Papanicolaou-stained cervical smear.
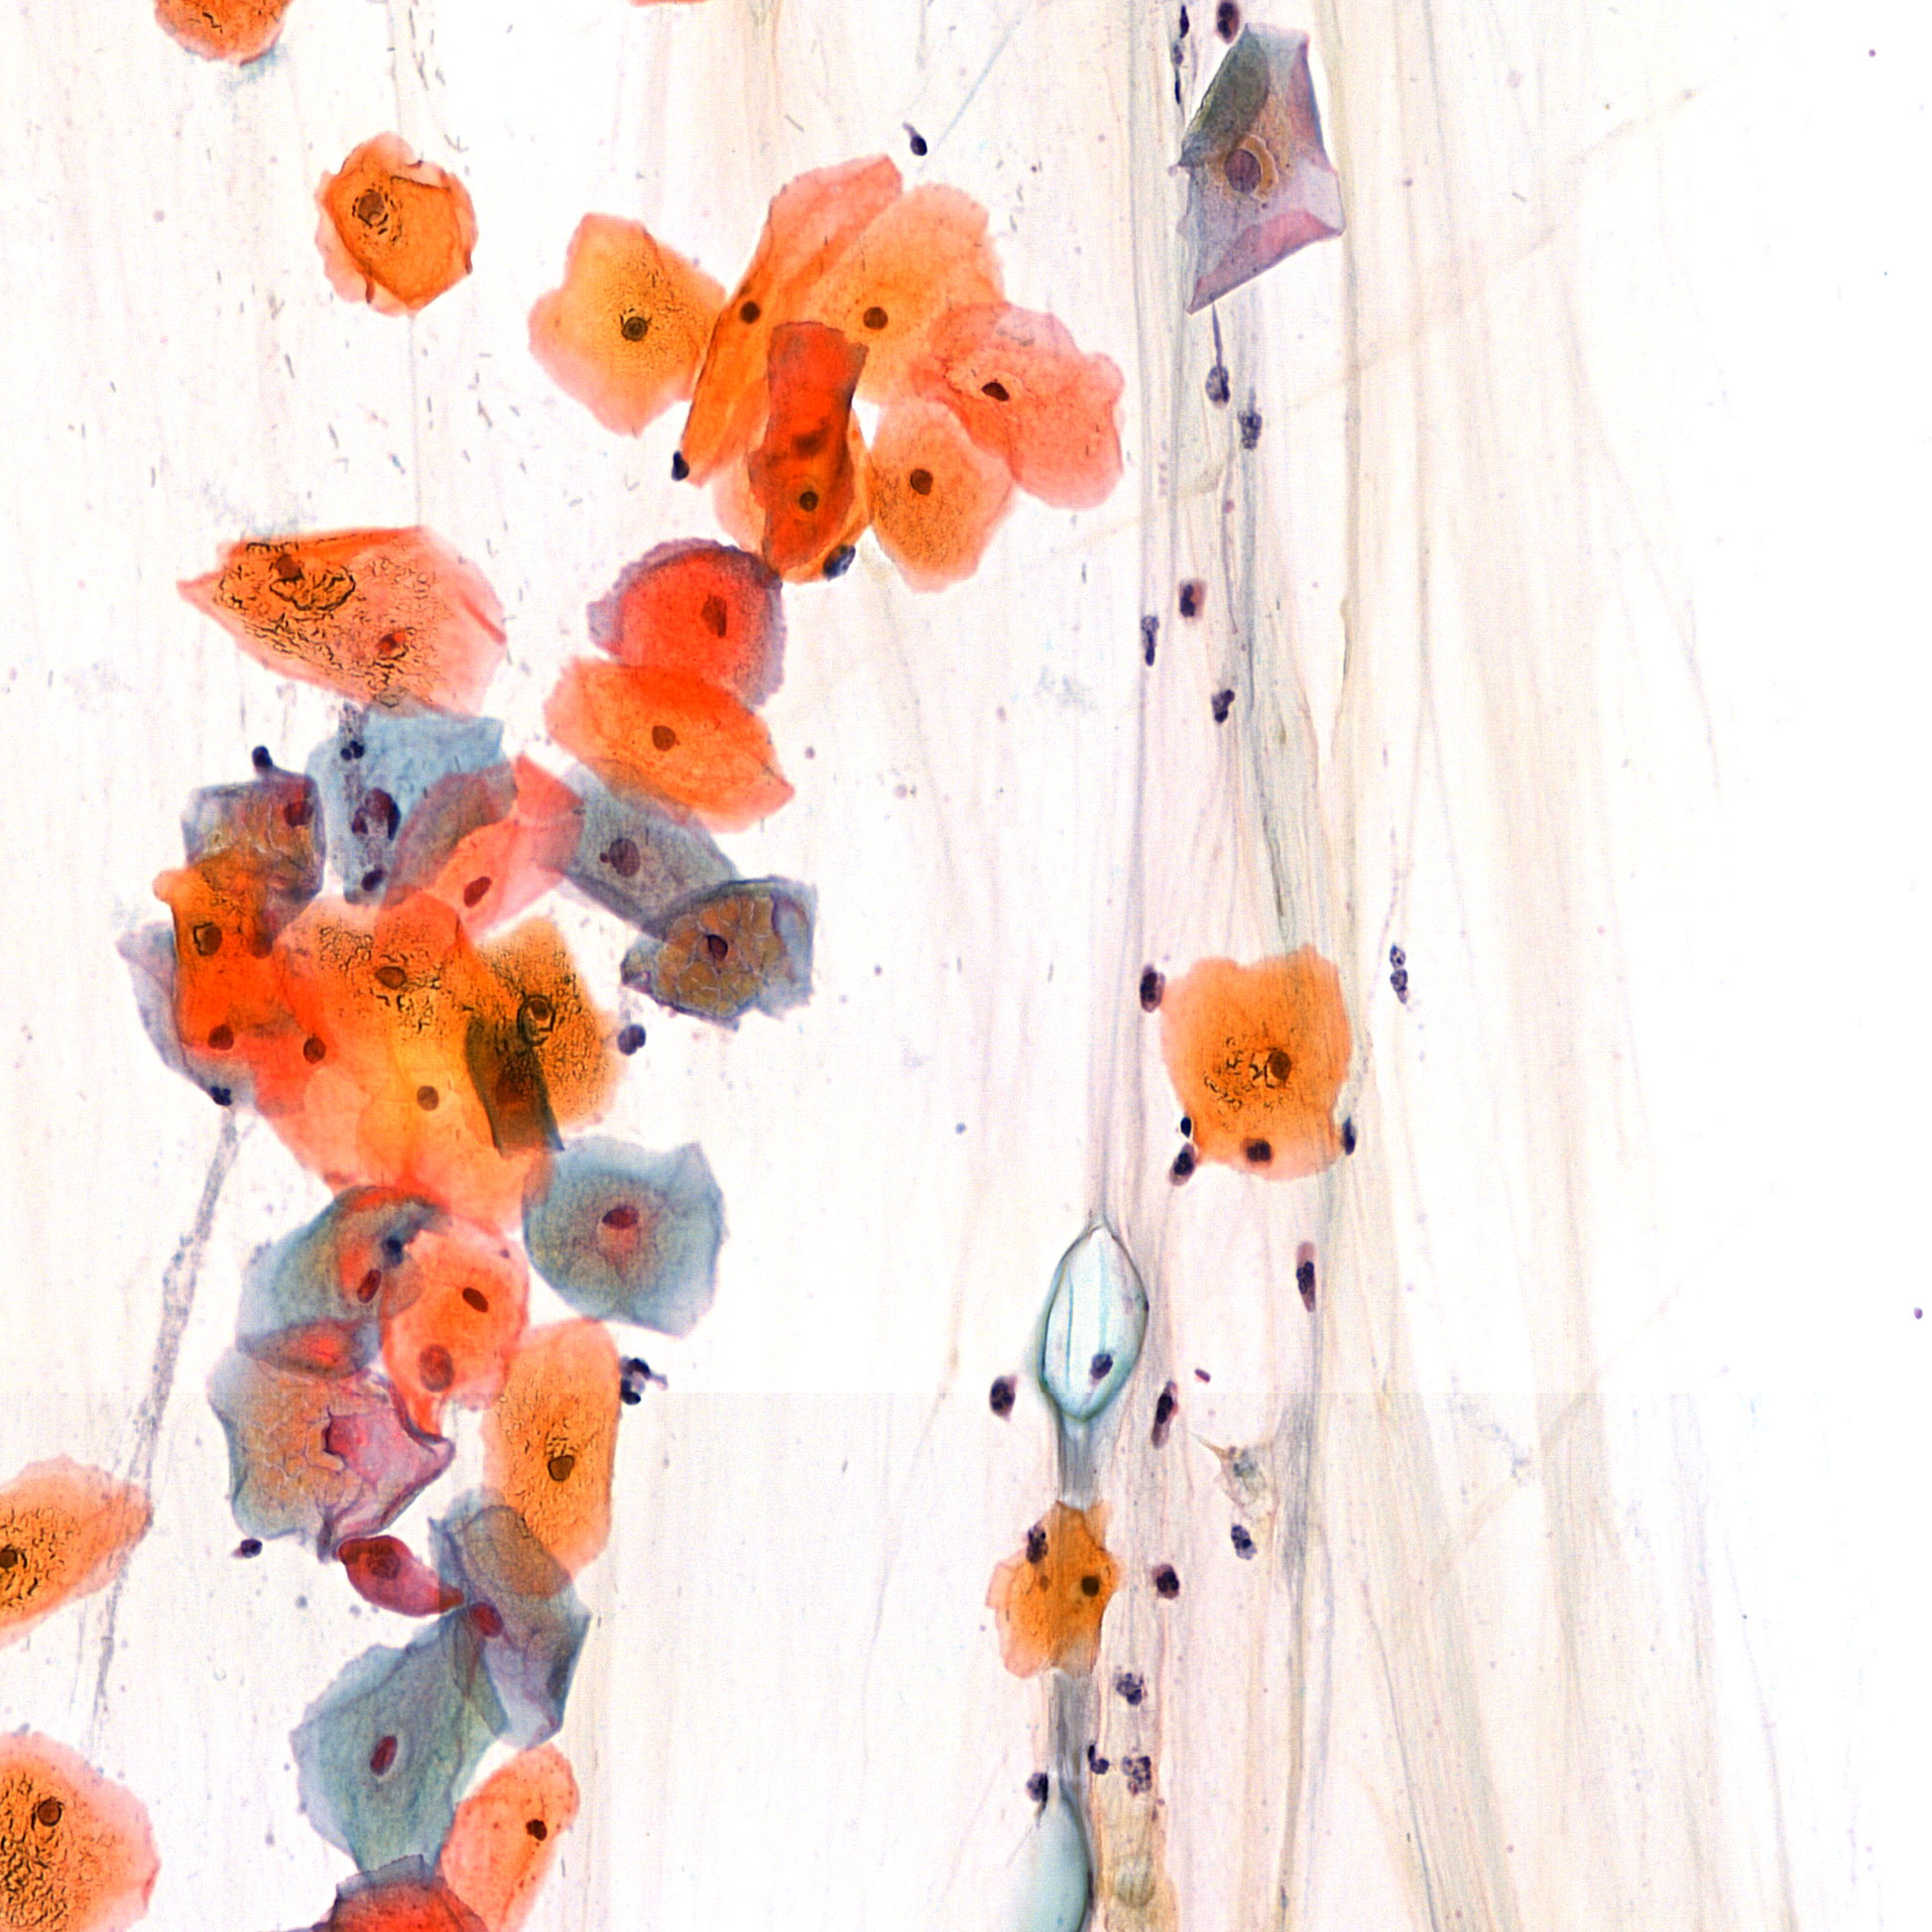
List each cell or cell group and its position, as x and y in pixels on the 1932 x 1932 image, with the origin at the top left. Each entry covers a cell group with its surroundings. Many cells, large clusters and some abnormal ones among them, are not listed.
- x=401, y=220: normal cells (NILM)
- x=357, y=625: normal cells (NILM)
- x=673, y=698: normal cells (NILM)
- x=1269, y=1069: normal cells (NILM)
- x=51, y=1579: normal cells (NILM)
- x=1065, y=1579: normal cells (NILM)
- x=91, y=1820: normal cells (NILM)